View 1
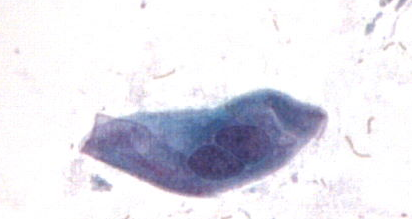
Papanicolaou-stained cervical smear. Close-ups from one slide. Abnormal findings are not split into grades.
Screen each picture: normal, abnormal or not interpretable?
Interpretation: epithelial cell abnormality.
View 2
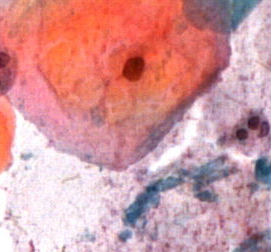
Classified as normal, NILM.
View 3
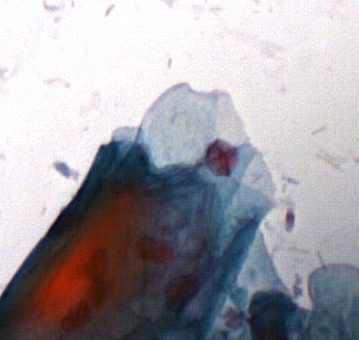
Interpretation: unsuitable for assessment.
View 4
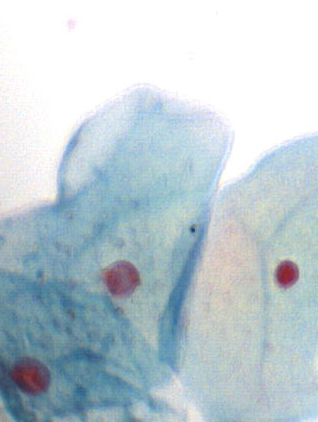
Seen here: normal, NILM.